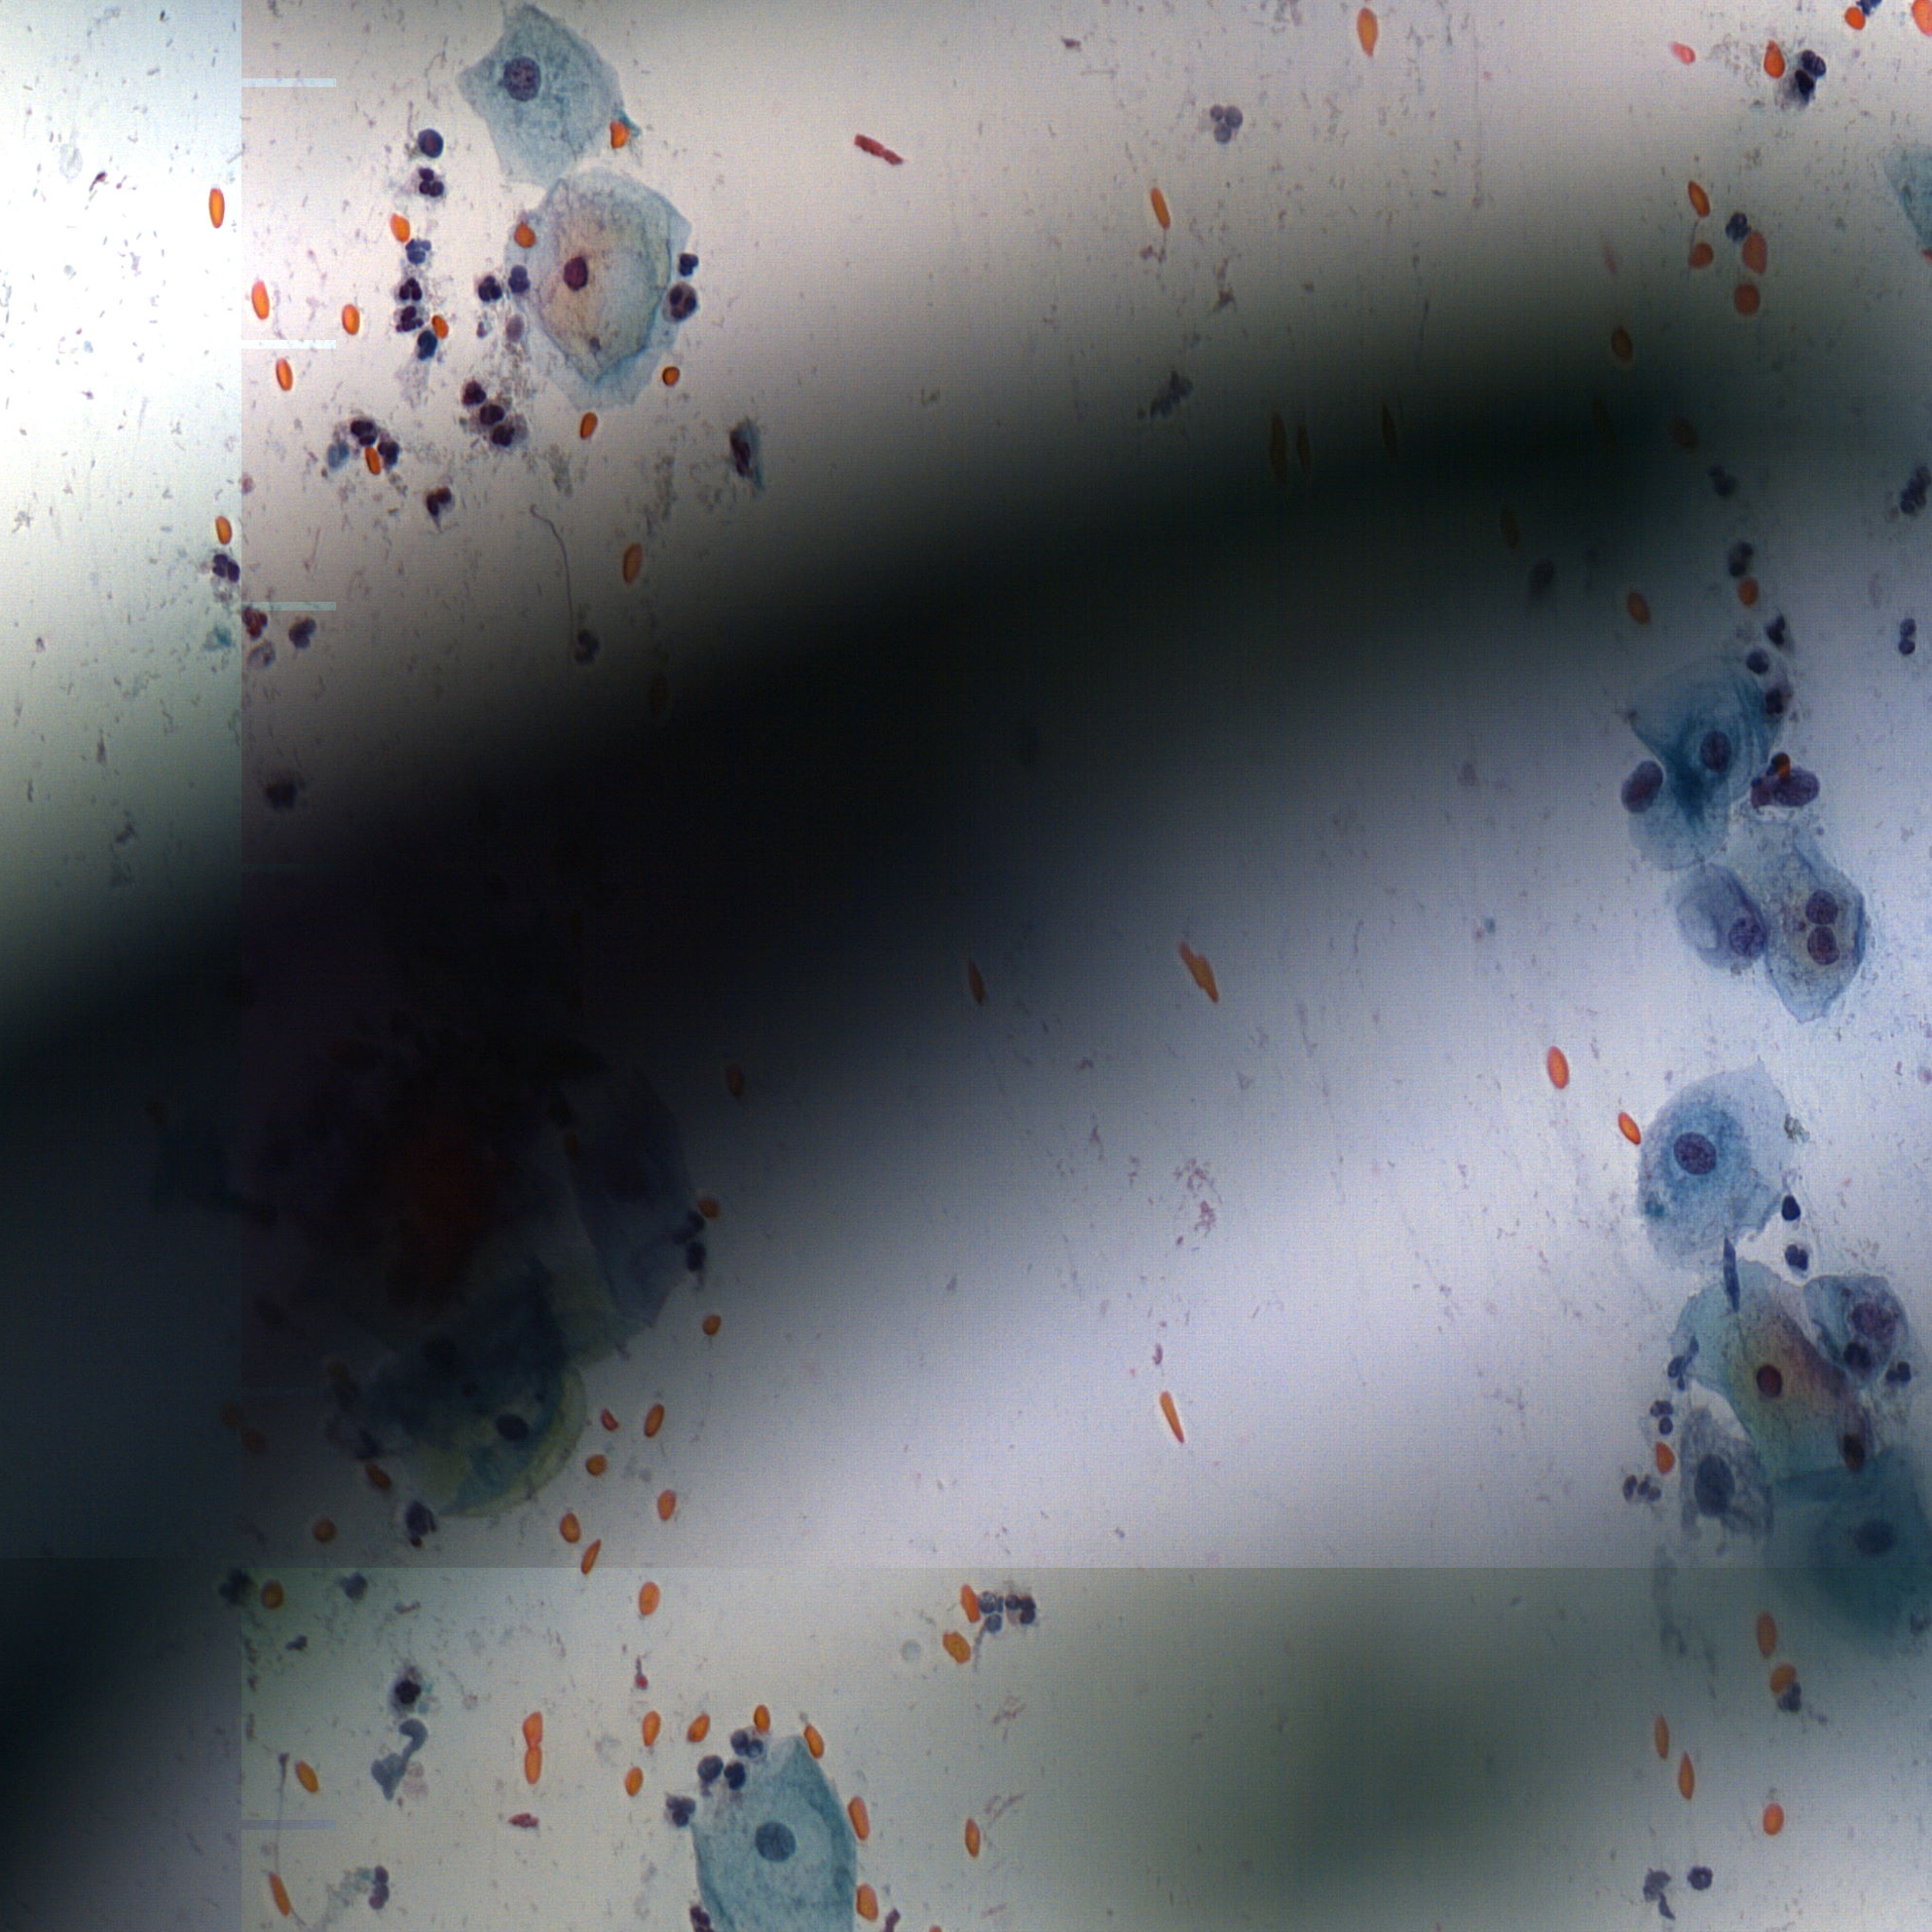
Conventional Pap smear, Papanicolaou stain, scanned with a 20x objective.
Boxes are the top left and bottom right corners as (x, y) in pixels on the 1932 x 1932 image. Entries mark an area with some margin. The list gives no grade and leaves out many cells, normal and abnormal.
Normal cells (NILM): (1557, 614), (1771, 833); (1548, 994), (1859, 1330)